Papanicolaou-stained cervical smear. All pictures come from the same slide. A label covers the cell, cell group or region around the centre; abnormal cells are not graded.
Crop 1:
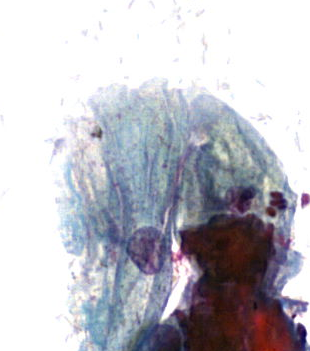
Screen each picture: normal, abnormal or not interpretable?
Read as epithelial cell abnormality.
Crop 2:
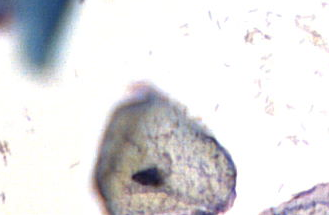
Interpretation: not interpretable.
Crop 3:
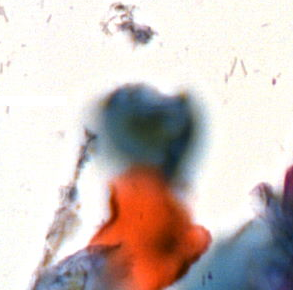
Interpretation: not interpretable.
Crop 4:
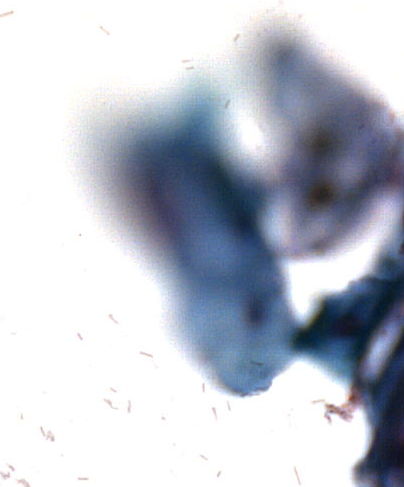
Read as not interpretable.
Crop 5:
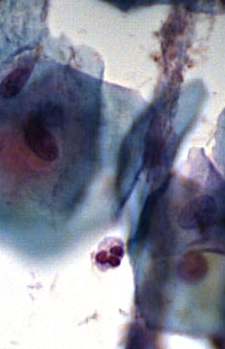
Seen here: not interpretable.